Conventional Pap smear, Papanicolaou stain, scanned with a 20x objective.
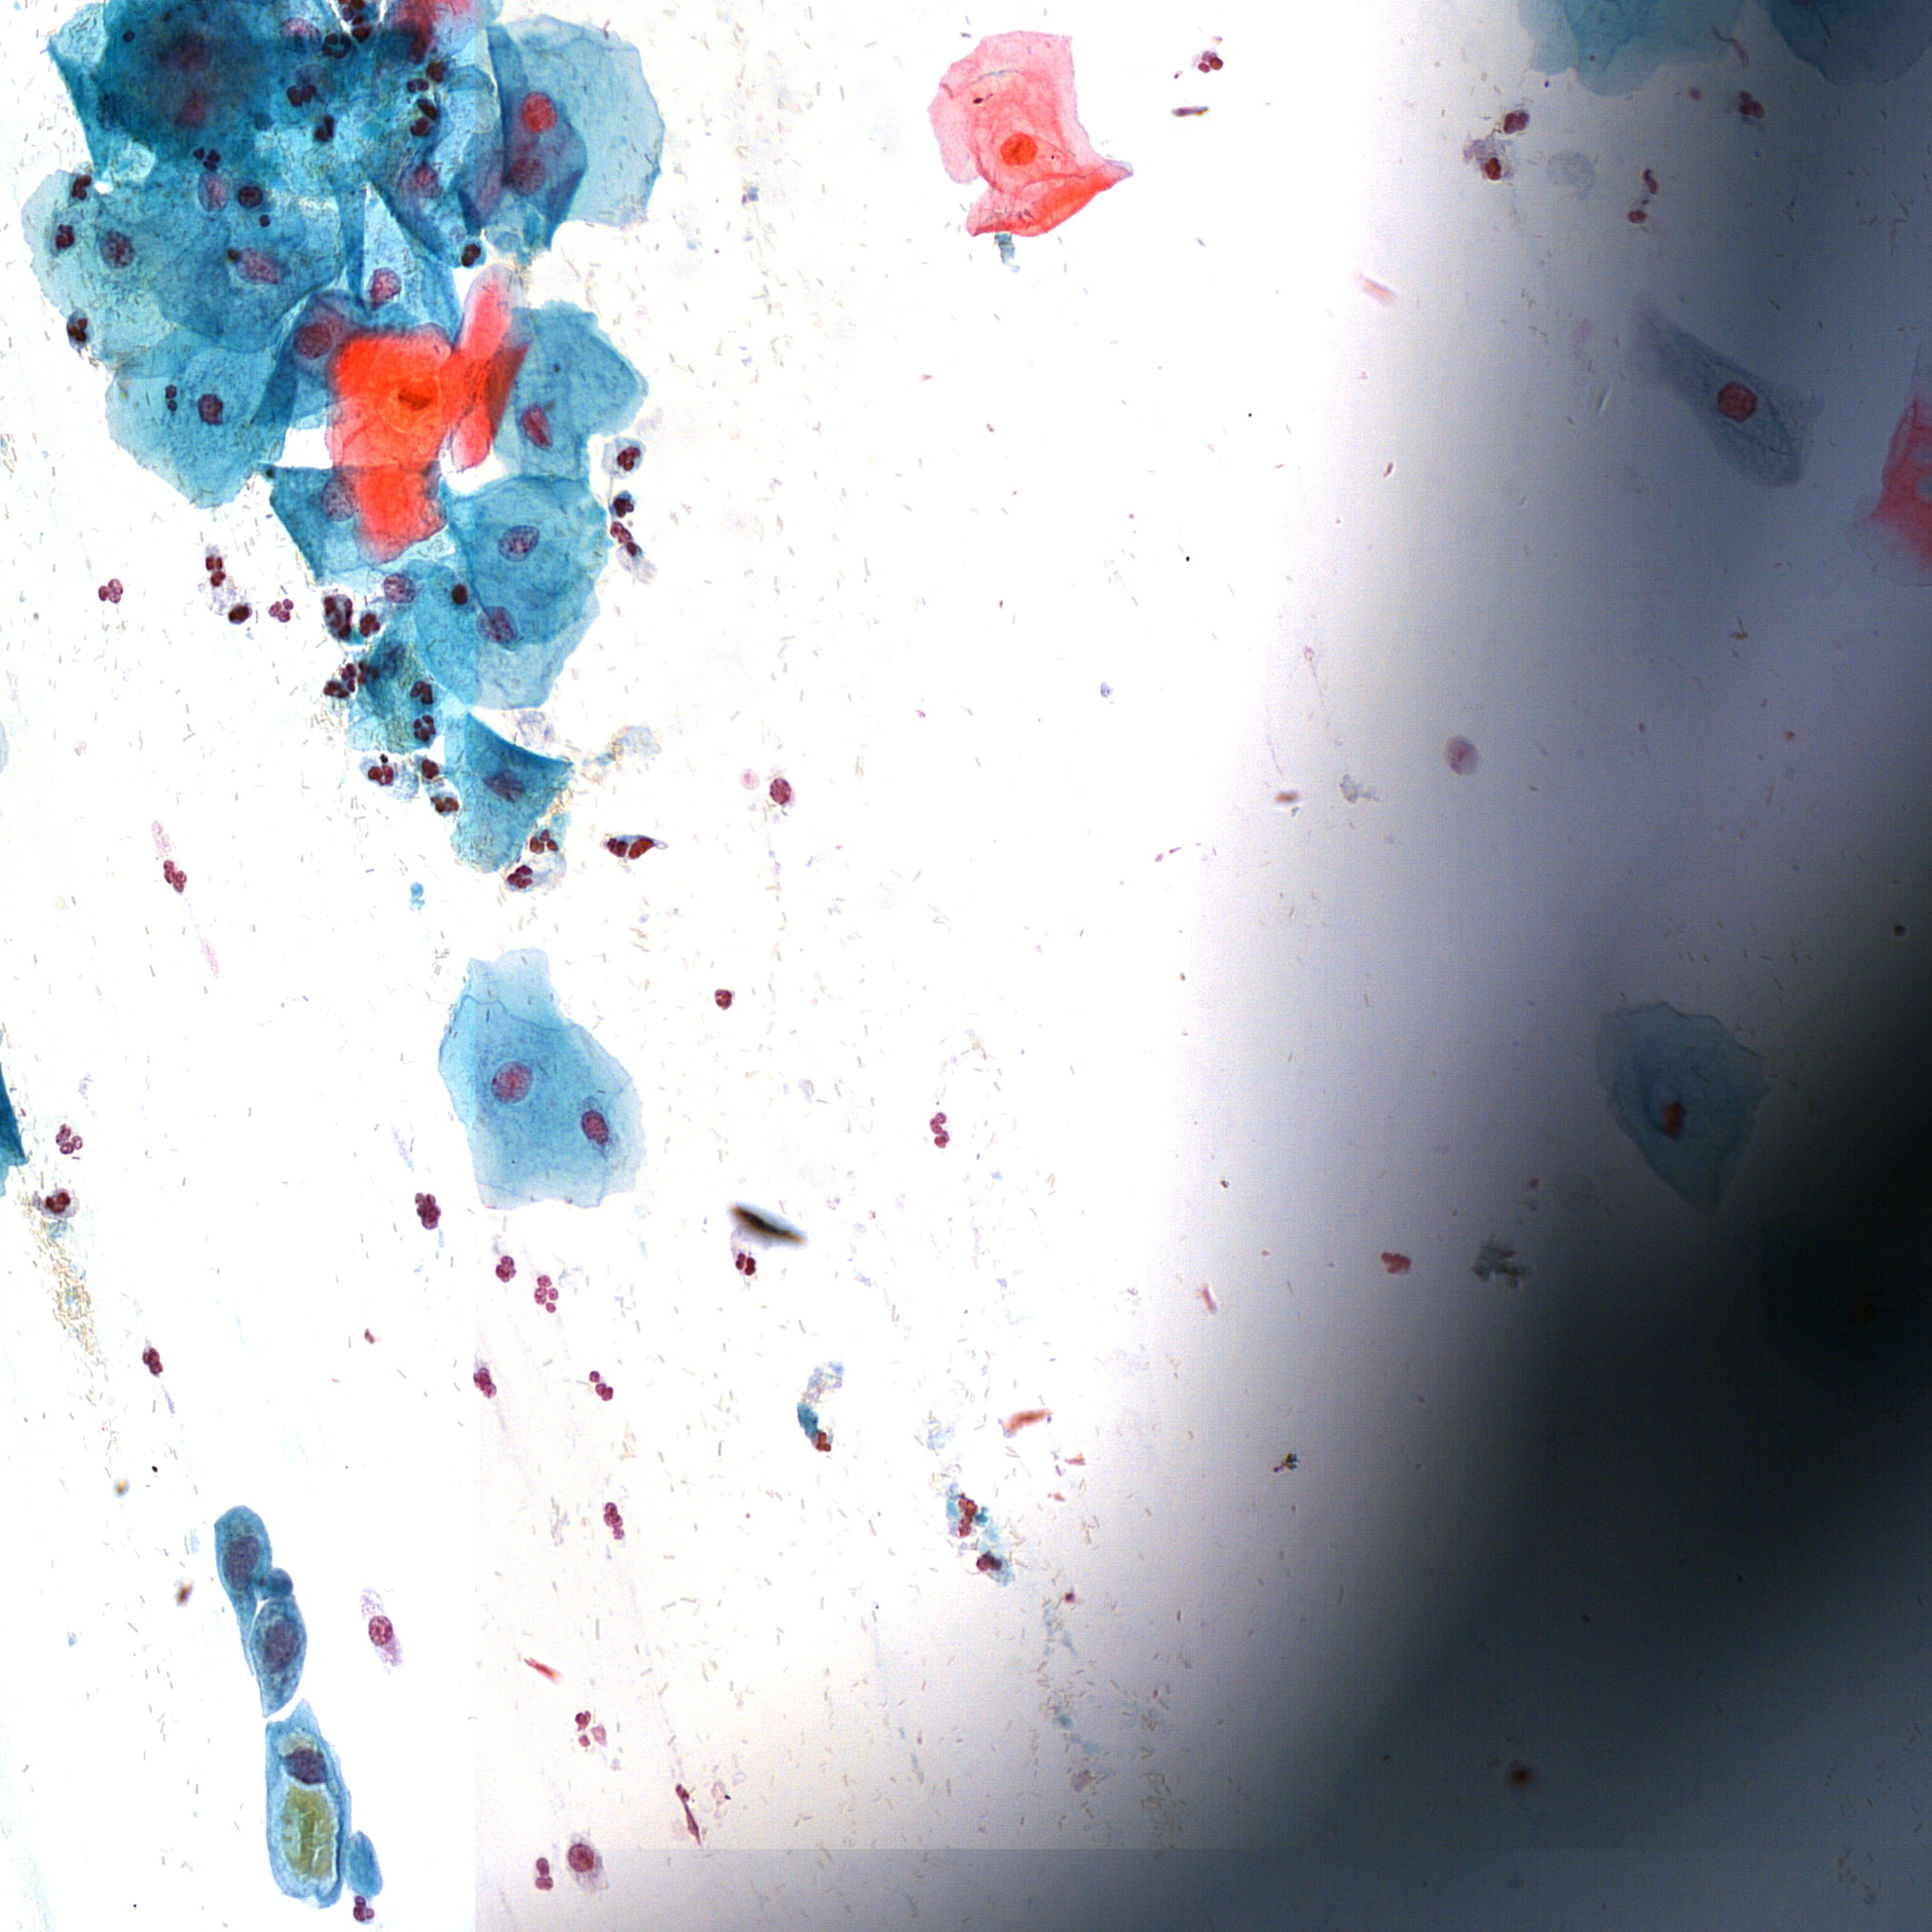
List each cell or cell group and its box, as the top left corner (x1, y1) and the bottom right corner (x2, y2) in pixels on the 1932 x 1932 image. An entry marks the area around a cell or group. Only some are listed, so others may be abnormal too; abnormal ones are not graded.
Abnormal epithelial cells: x1=172, y1=1570, x2=385, y2=1782
No epithelial abnormality (NILM): x1=355, y1=633, x2=659, y2=958